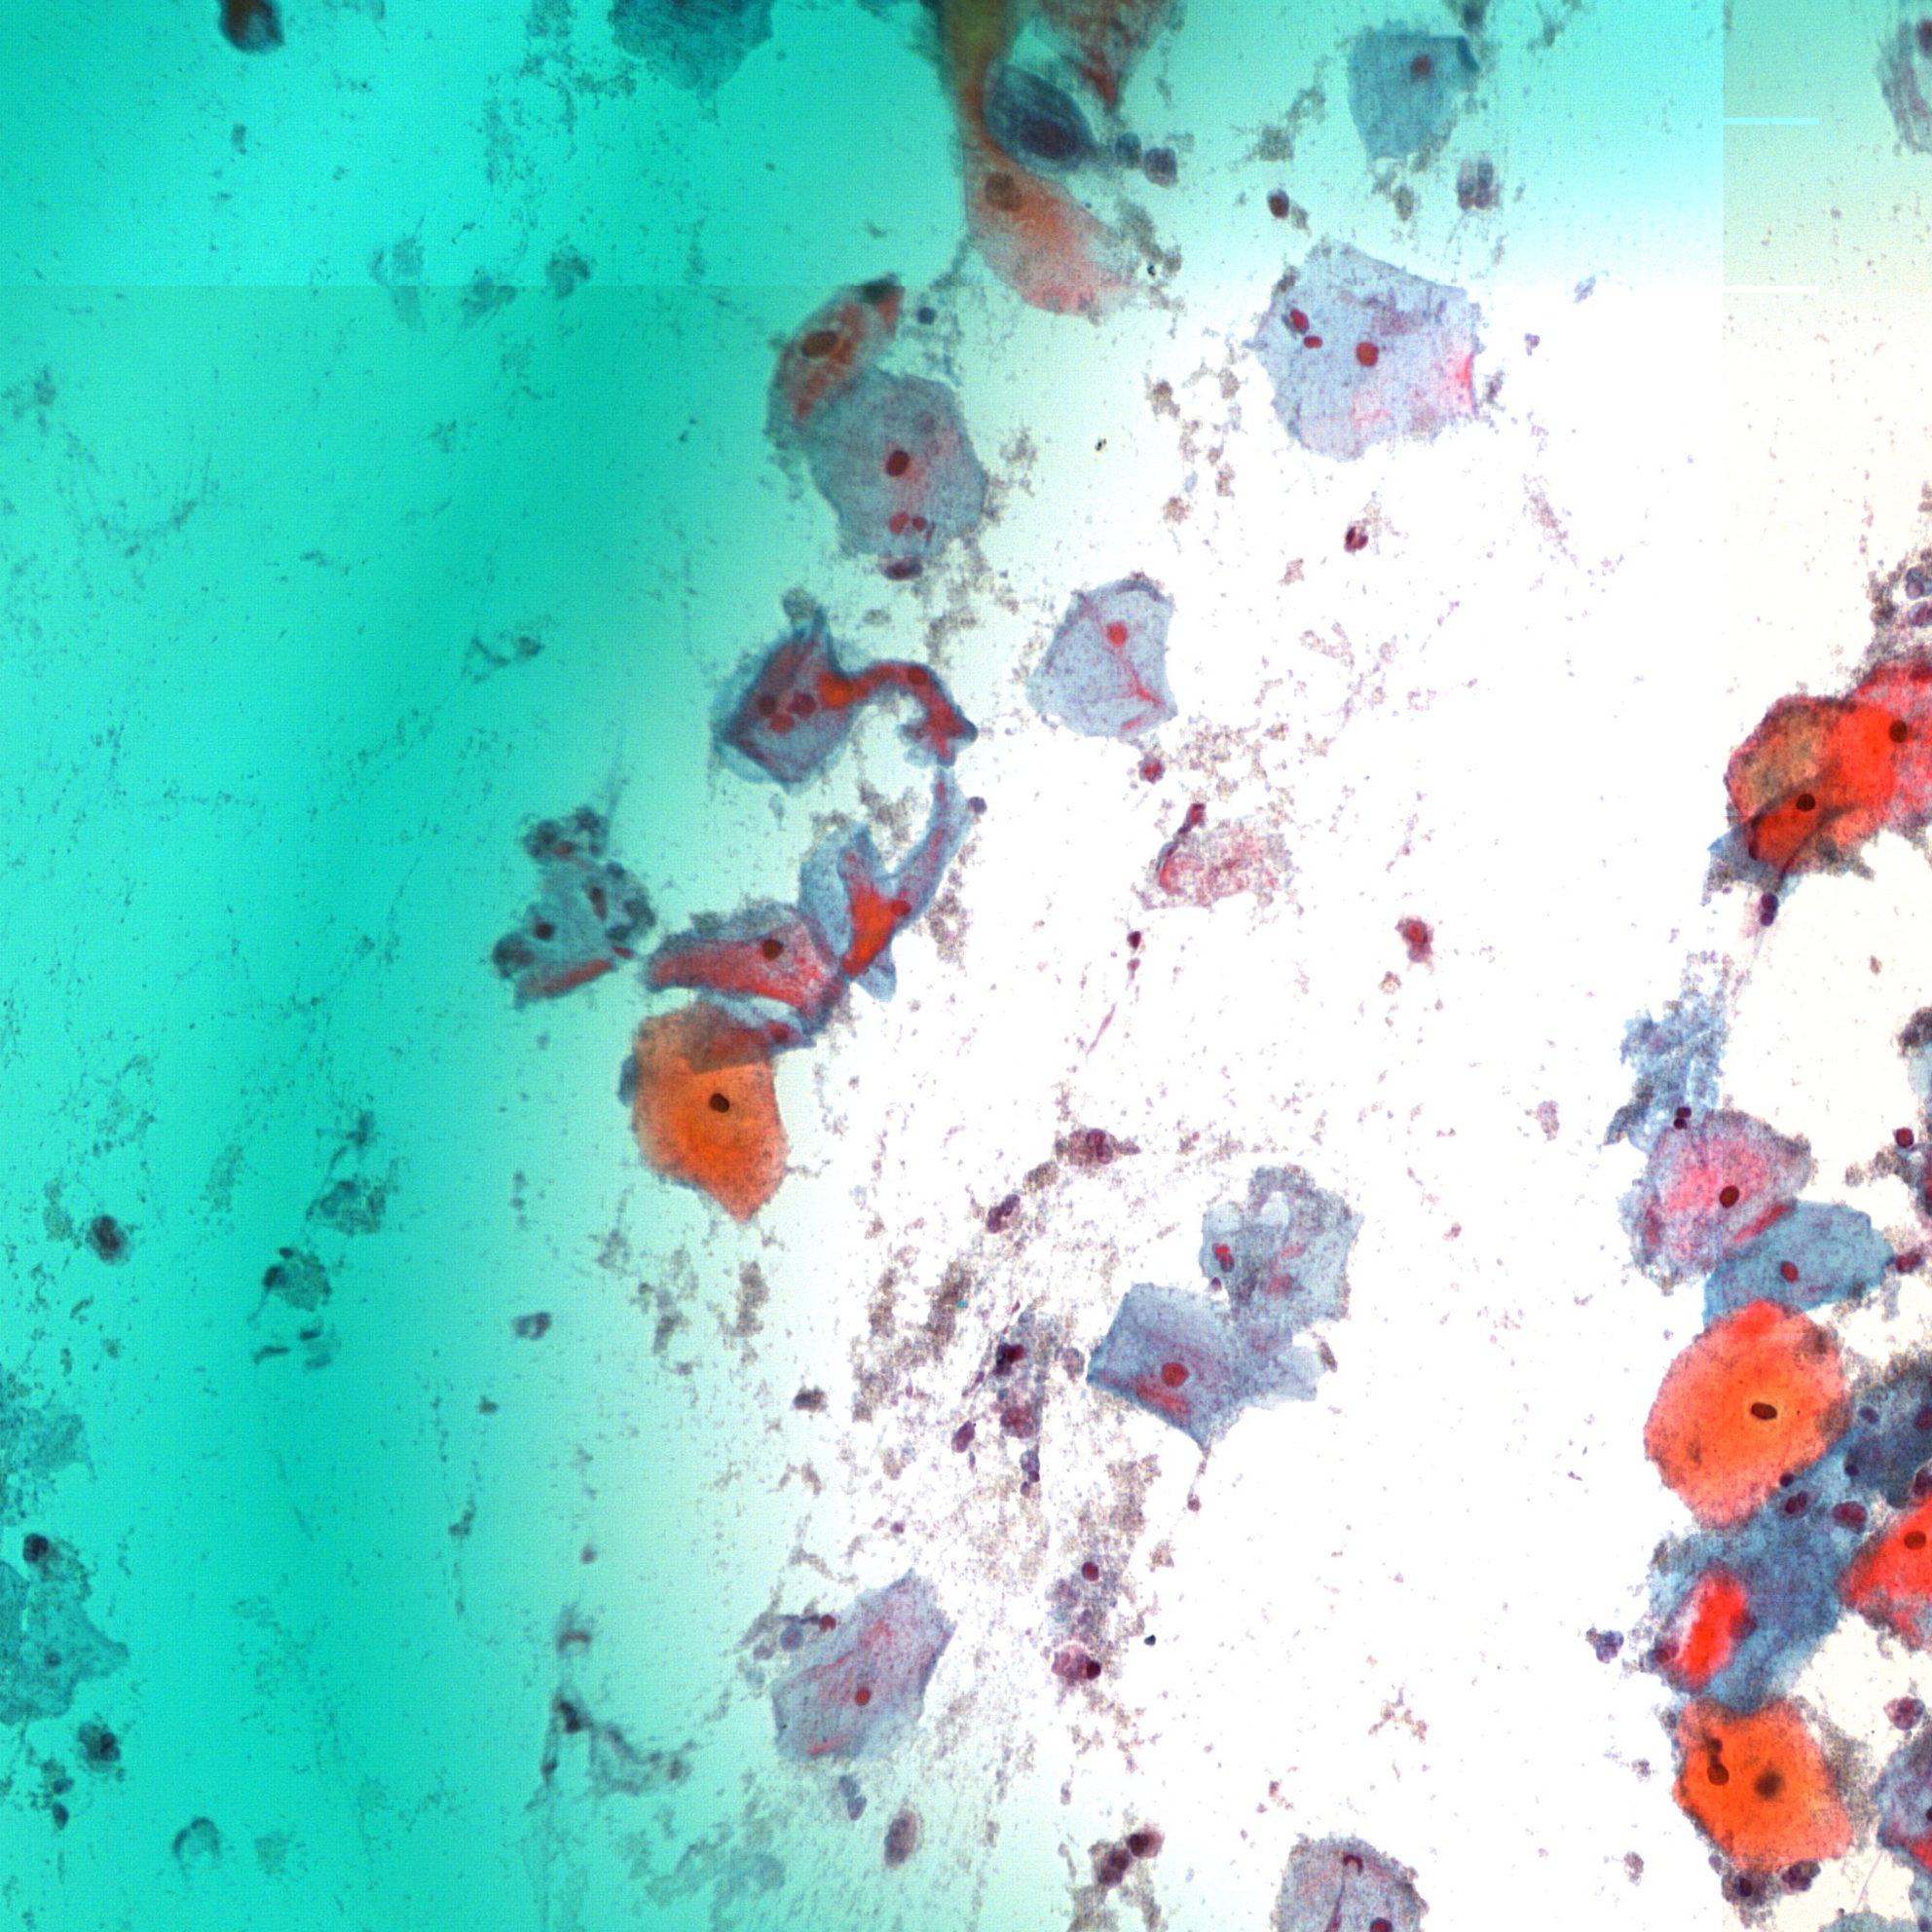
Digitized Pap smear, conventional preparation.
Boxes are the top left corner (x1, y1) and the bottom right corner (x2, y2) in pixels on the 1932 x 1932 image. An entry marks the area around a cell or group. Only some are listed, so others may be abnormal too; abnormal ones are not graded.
1. Epithelial cell abnormality: x1=1030, y1=0, x2=1387, y2=211
2. Epithelial cell abnormality: x1=895, y1=0, x2=1181, y2=259
3. Normal cells (NILM): x1=1224, y1=0, x2=1850, y2=259